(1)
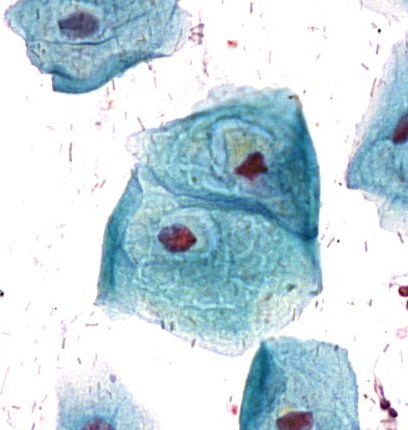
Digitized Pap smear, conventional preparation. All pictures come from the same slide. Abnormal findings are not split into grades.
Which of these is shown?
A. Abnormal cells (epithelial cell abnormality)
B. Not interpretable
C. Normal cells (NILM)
C. Normal cells (NILM)
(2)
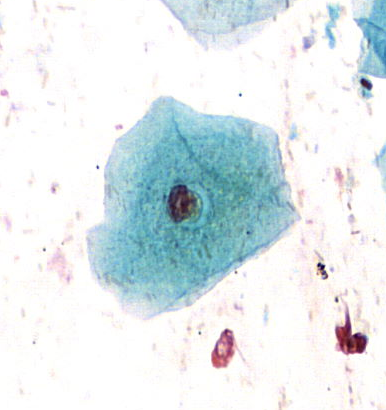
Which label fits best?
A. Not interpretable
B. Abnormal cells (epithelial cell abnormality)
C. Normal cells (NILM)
C. Normal cells (NILM)
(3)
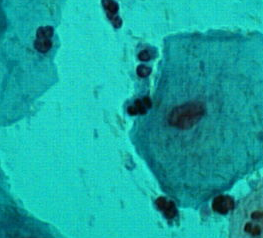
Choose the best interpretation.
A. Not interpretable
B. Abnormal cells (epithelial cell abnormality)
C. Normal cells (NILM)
C. Normal cells (NILM)